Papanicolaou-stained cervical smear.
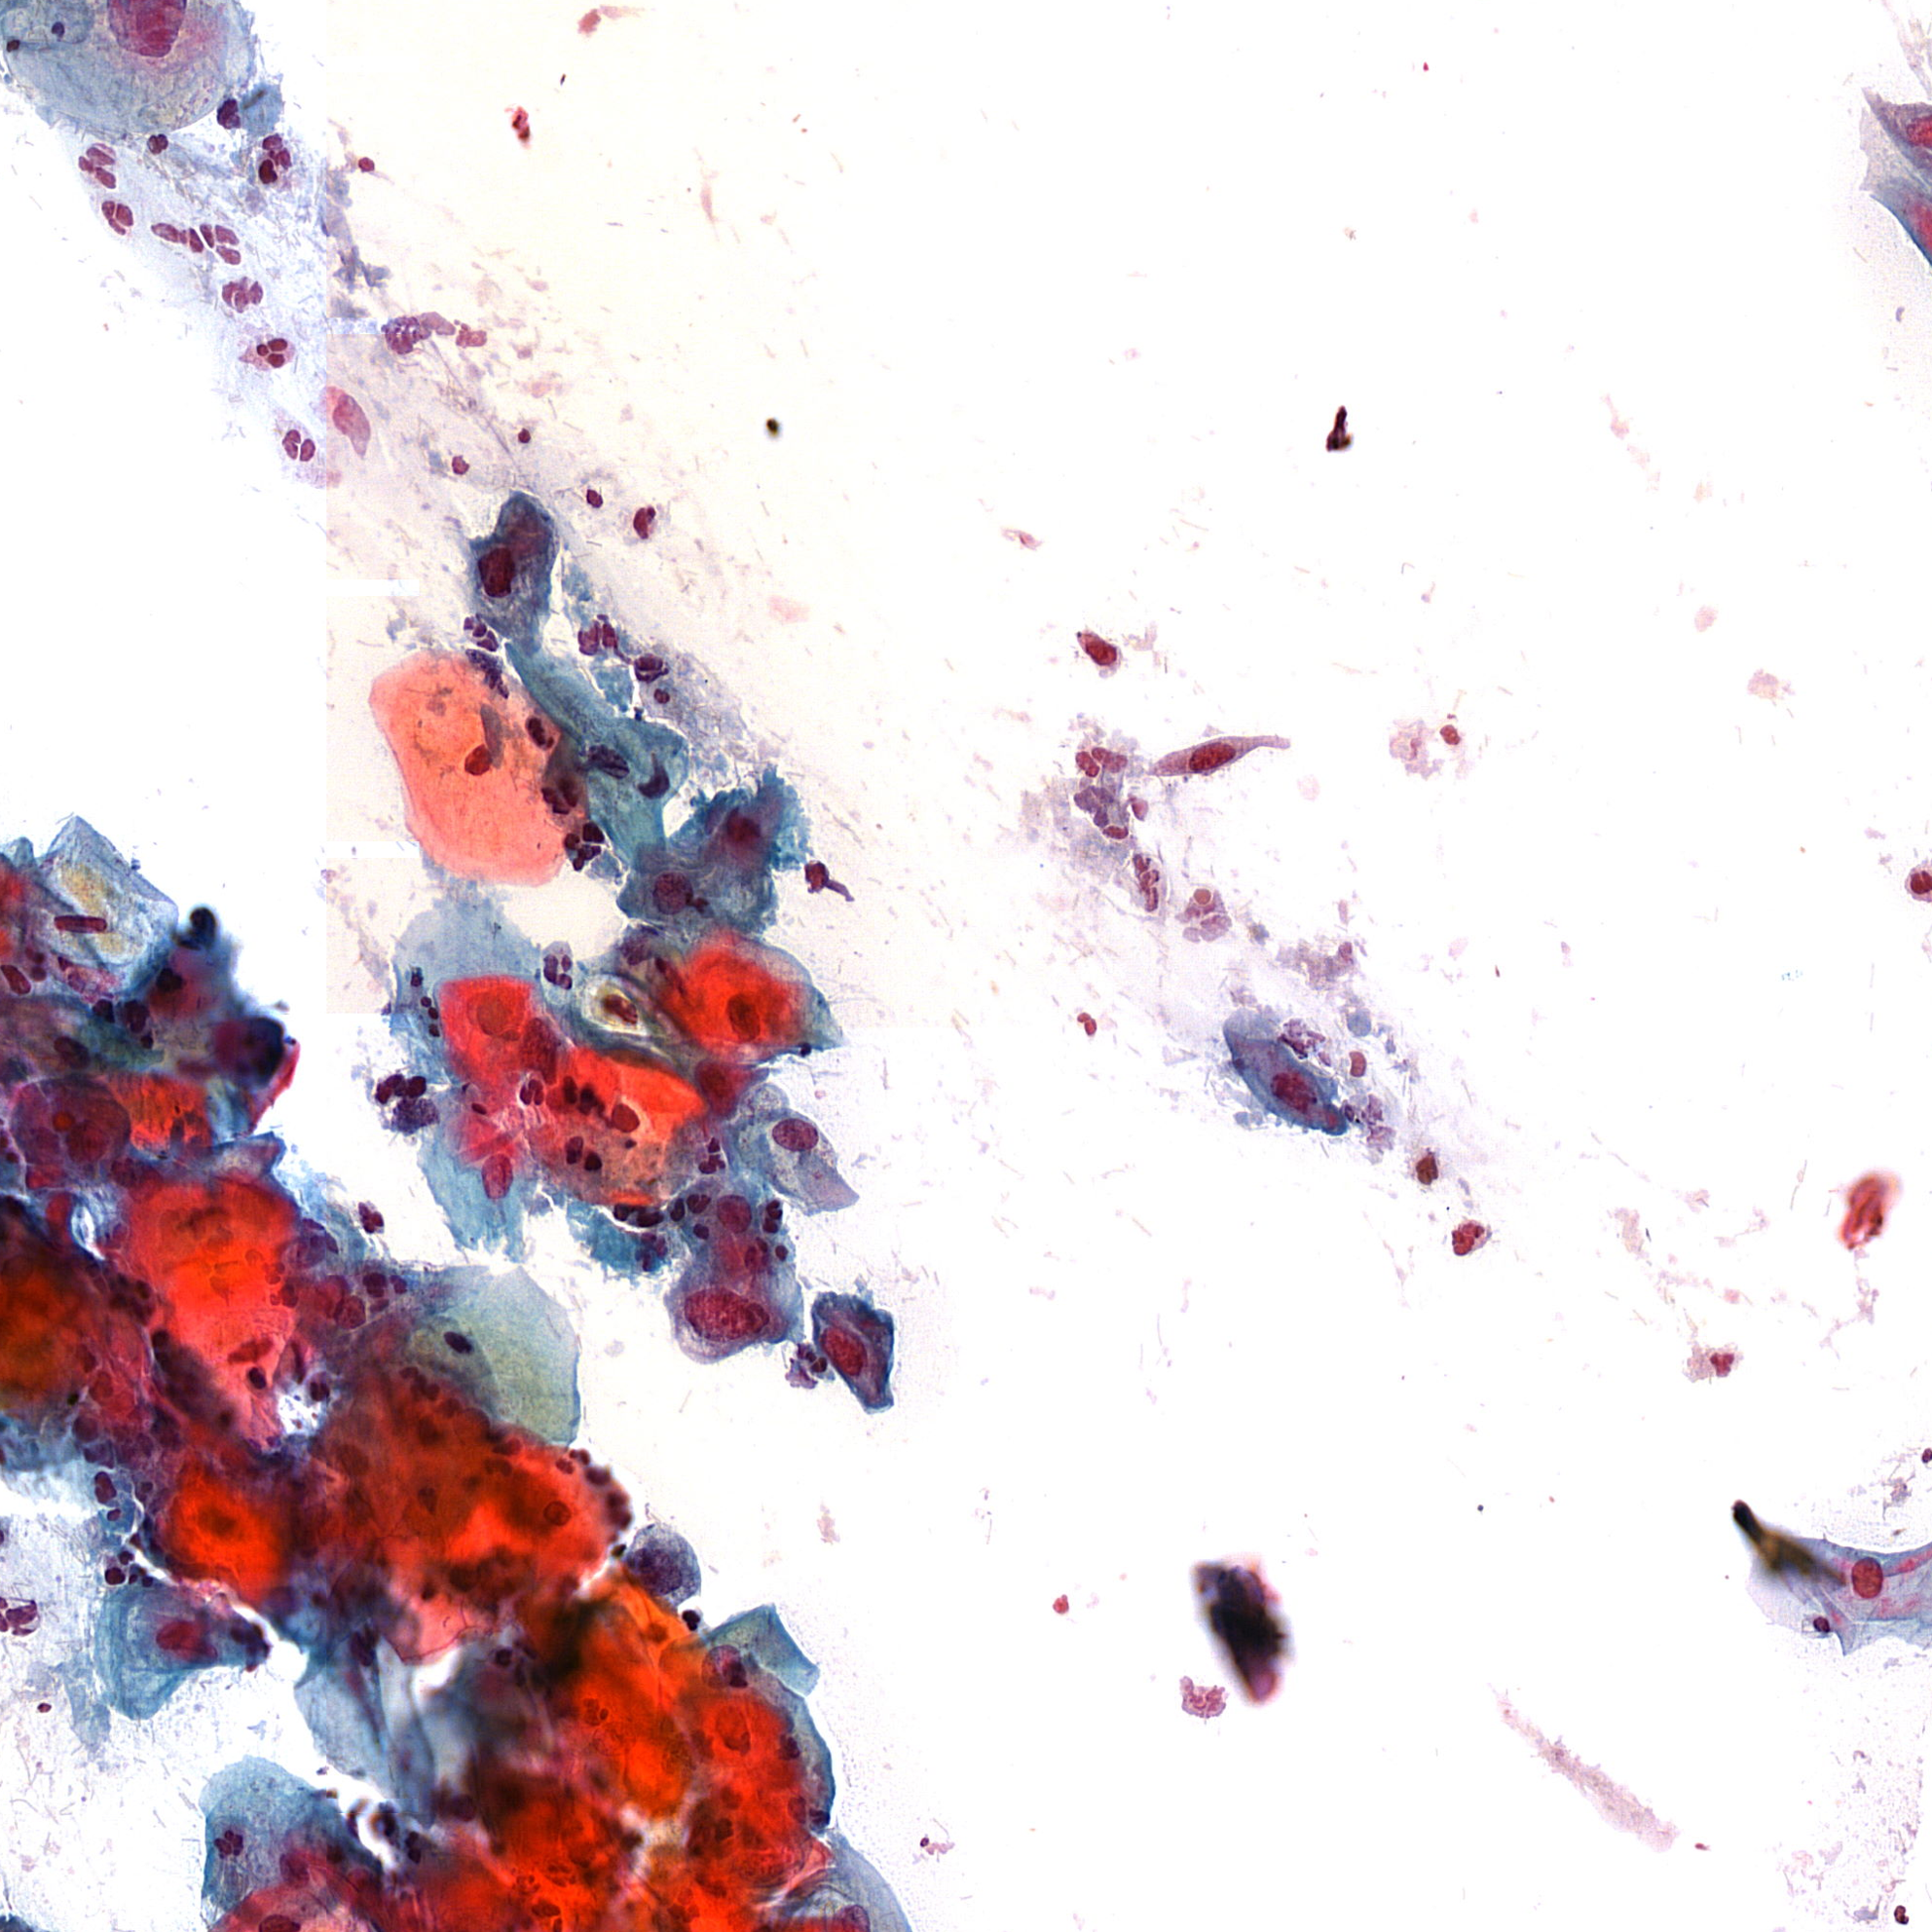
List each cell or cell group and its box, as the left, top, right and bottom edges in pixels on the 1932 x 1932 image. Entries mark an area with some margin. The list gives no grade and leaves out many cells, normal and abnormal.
Epithelial cell abnormality: left=0, top=0, right=347, bottom=230
Normal cells (NILM): left=2, top=1490, right=340, bottom=1804